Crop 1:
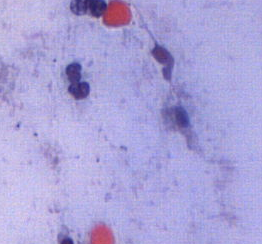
Cervical cytology (conventional smear), Papanicolaou stain.
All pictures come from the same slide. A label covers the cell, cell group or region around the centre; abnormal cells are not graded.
Read as not suitable for evaluation.
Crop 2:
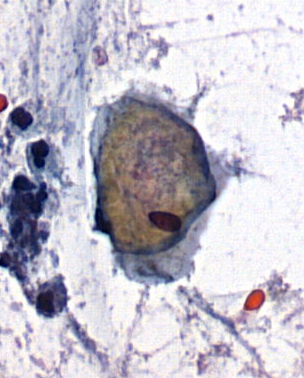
Interpretation: negative for intraepithelial lesion or malignancy (NILM).
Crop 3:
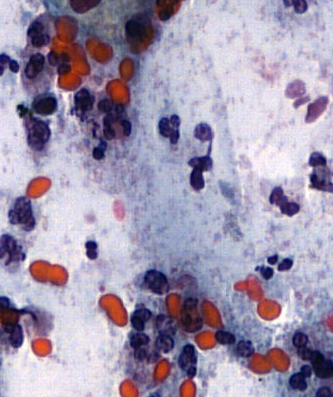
Seen here: not suitable for evaluation.
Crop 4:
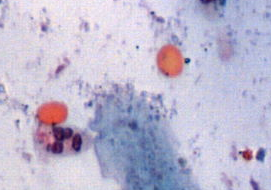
Not suitable for evaluation.
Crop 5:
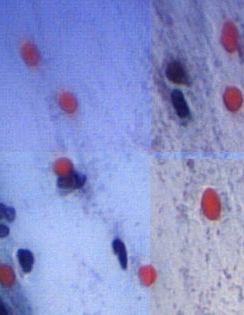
Not suitable for evaluation.
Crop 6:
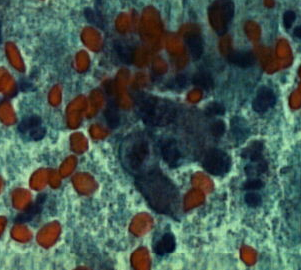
Classified as not suitable for evaluation.